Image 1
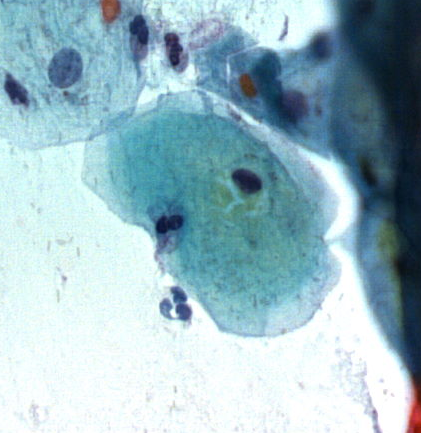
Papanicolaou-stained cervical smear.
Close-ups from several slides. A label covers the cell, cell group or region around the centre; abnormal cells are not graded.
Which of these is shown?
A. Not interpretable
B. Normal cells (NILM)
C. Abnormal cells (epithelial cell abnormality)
B. Normal cells (NILM)
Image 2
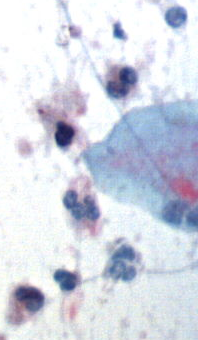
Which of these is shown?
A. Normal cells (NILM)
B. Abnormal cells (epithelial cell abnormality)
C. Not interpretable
C. Not interpretable